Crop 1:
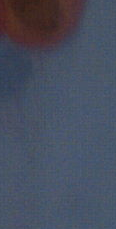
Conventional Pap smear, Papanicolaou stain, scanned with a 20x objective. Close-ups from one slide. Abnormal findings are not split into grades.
{"screening_result": "not interpretable"}
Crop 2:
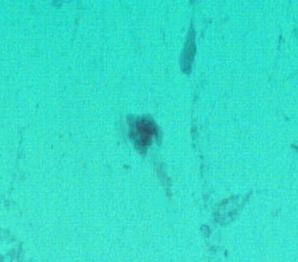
{"screening_result": "not interpretable"}
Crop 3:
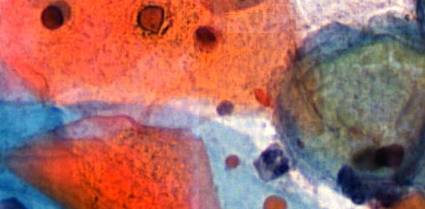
{"screening_result": "not interpretable"}
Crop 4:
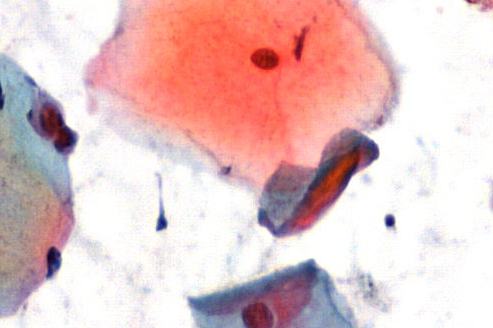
{"screening_result": "not interpretable"}
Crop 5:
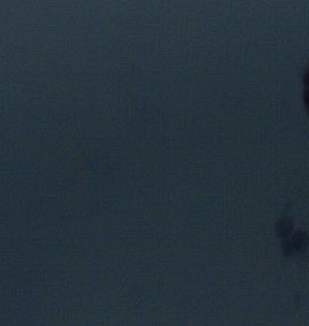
{"screening_result": "not interpretable"}
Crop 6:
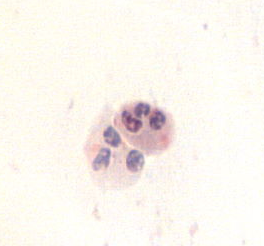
{"screening_result": "not interpretable"}